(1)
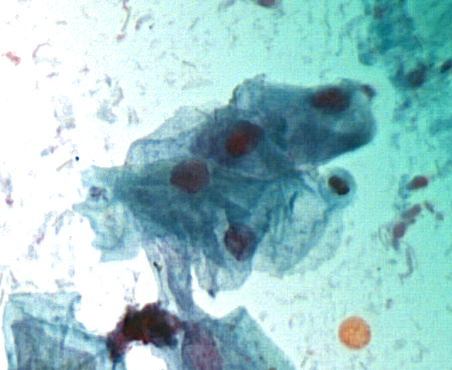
Digitized Pap smear, conventional preparation.
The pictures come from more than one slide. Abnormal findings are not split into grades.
Seen here: abnormal cells (epithelial cell abnormality).
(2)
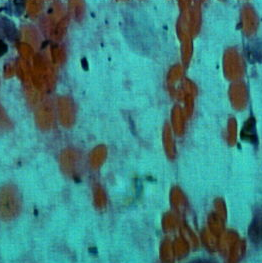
Interpretation: not interpretable.
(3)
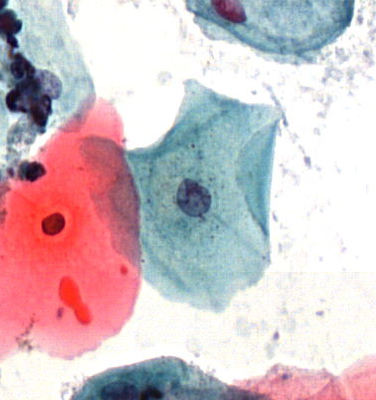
Classified as no epithelial abnormality (NILM).
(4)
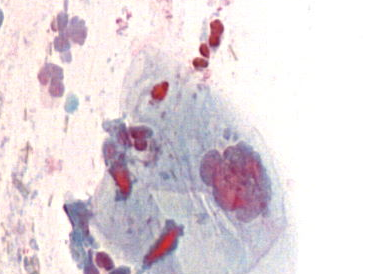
Read as abnormal cells (epithelial cell abnormality).